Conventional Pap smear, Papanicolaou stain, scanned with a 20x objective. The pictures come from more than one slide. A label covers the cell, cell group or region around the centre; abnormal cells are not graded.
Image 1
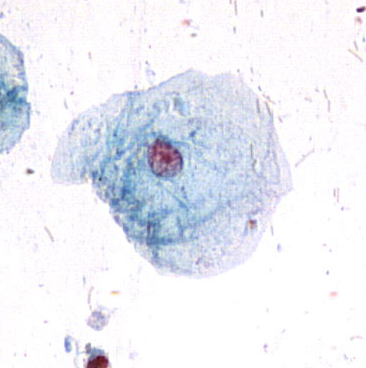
Normal cells (NILM).
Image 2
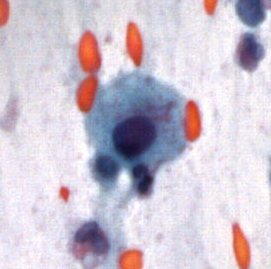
Classified as abnormal cells (epithelial cell abnormality).
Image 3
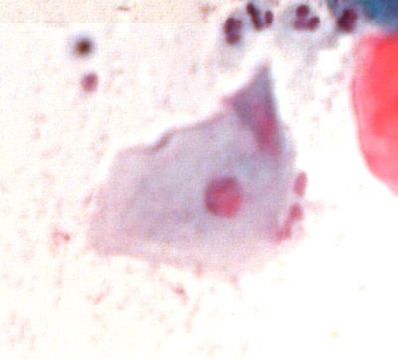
Interpretation: unsuitable for assessment.
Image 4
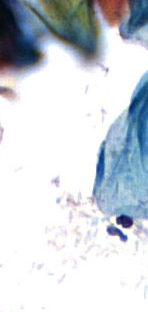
Seen here: unsuitable for assessment.
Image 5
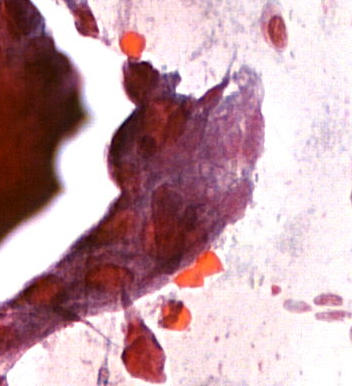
Read as abnormal cells (epithelial cell abnormality).